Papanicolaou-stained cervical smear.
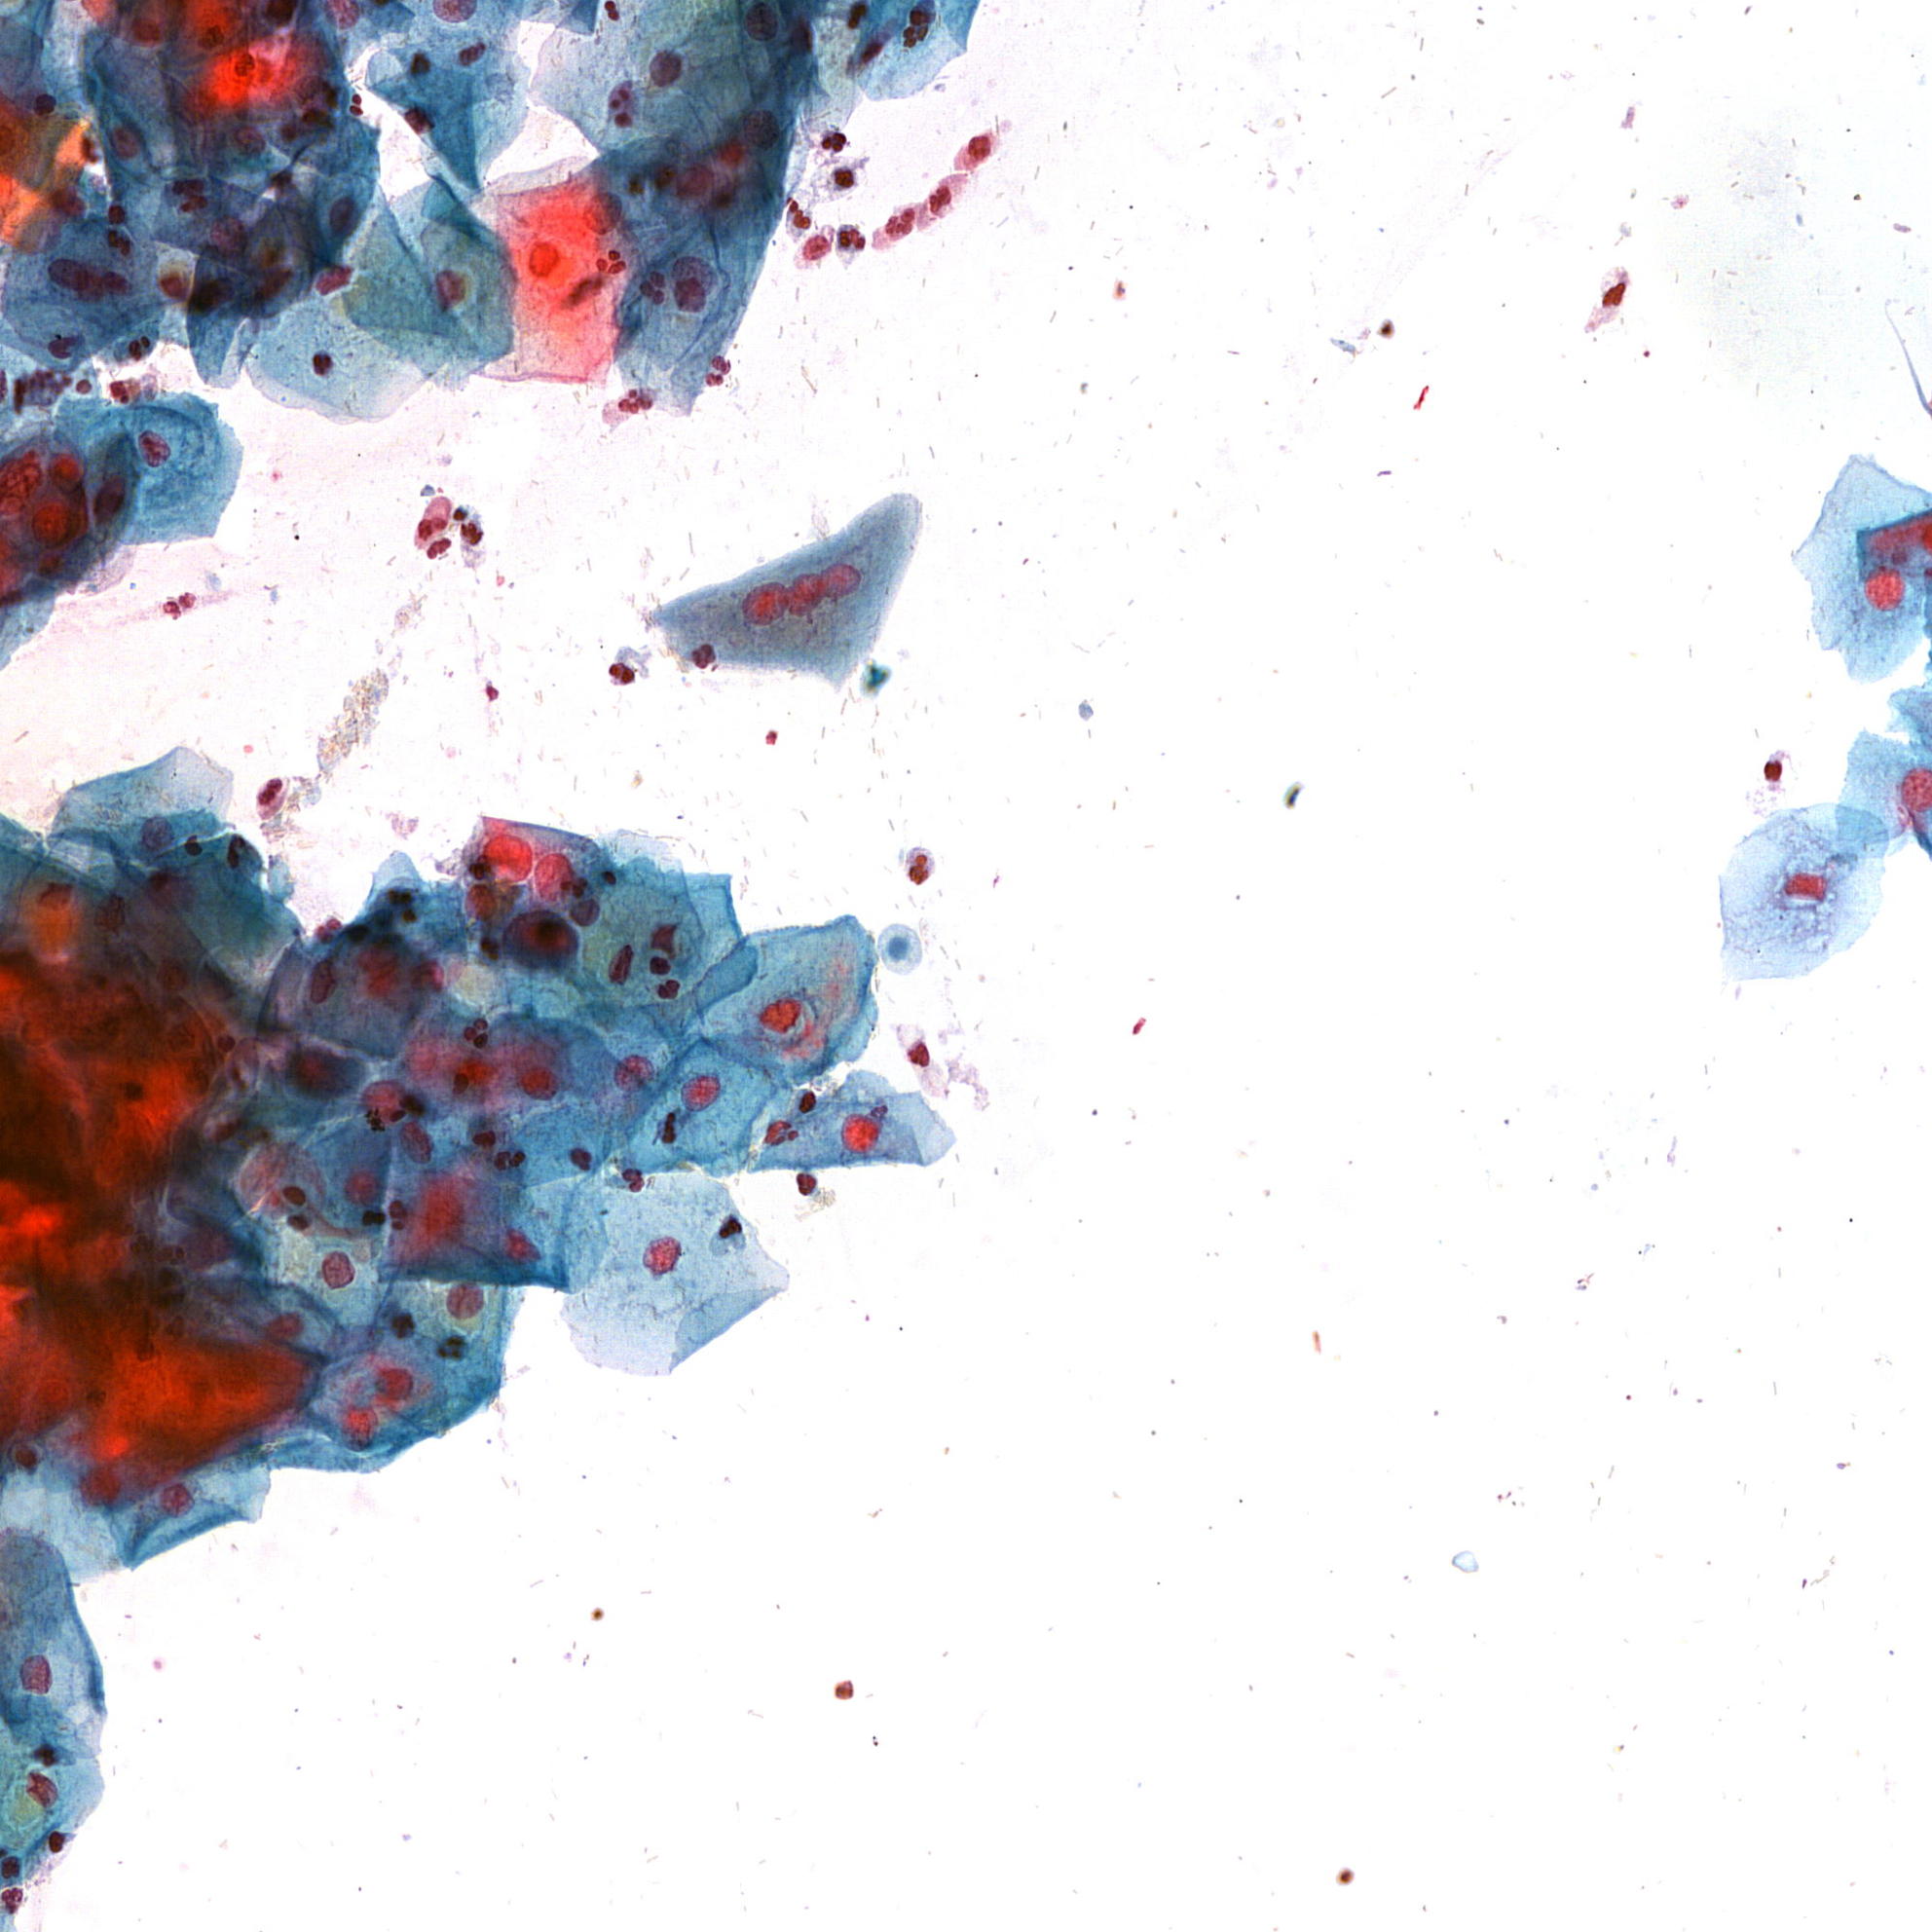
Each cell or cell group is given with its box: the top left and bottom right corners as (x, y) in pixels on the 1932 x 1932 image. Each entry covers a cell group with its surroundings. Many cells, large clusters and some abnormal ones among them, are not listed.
Normal cells (NILM) at (1716, 375), (1932, 765)
Epithelial cell abnormality at (572, 424), (992, 765)